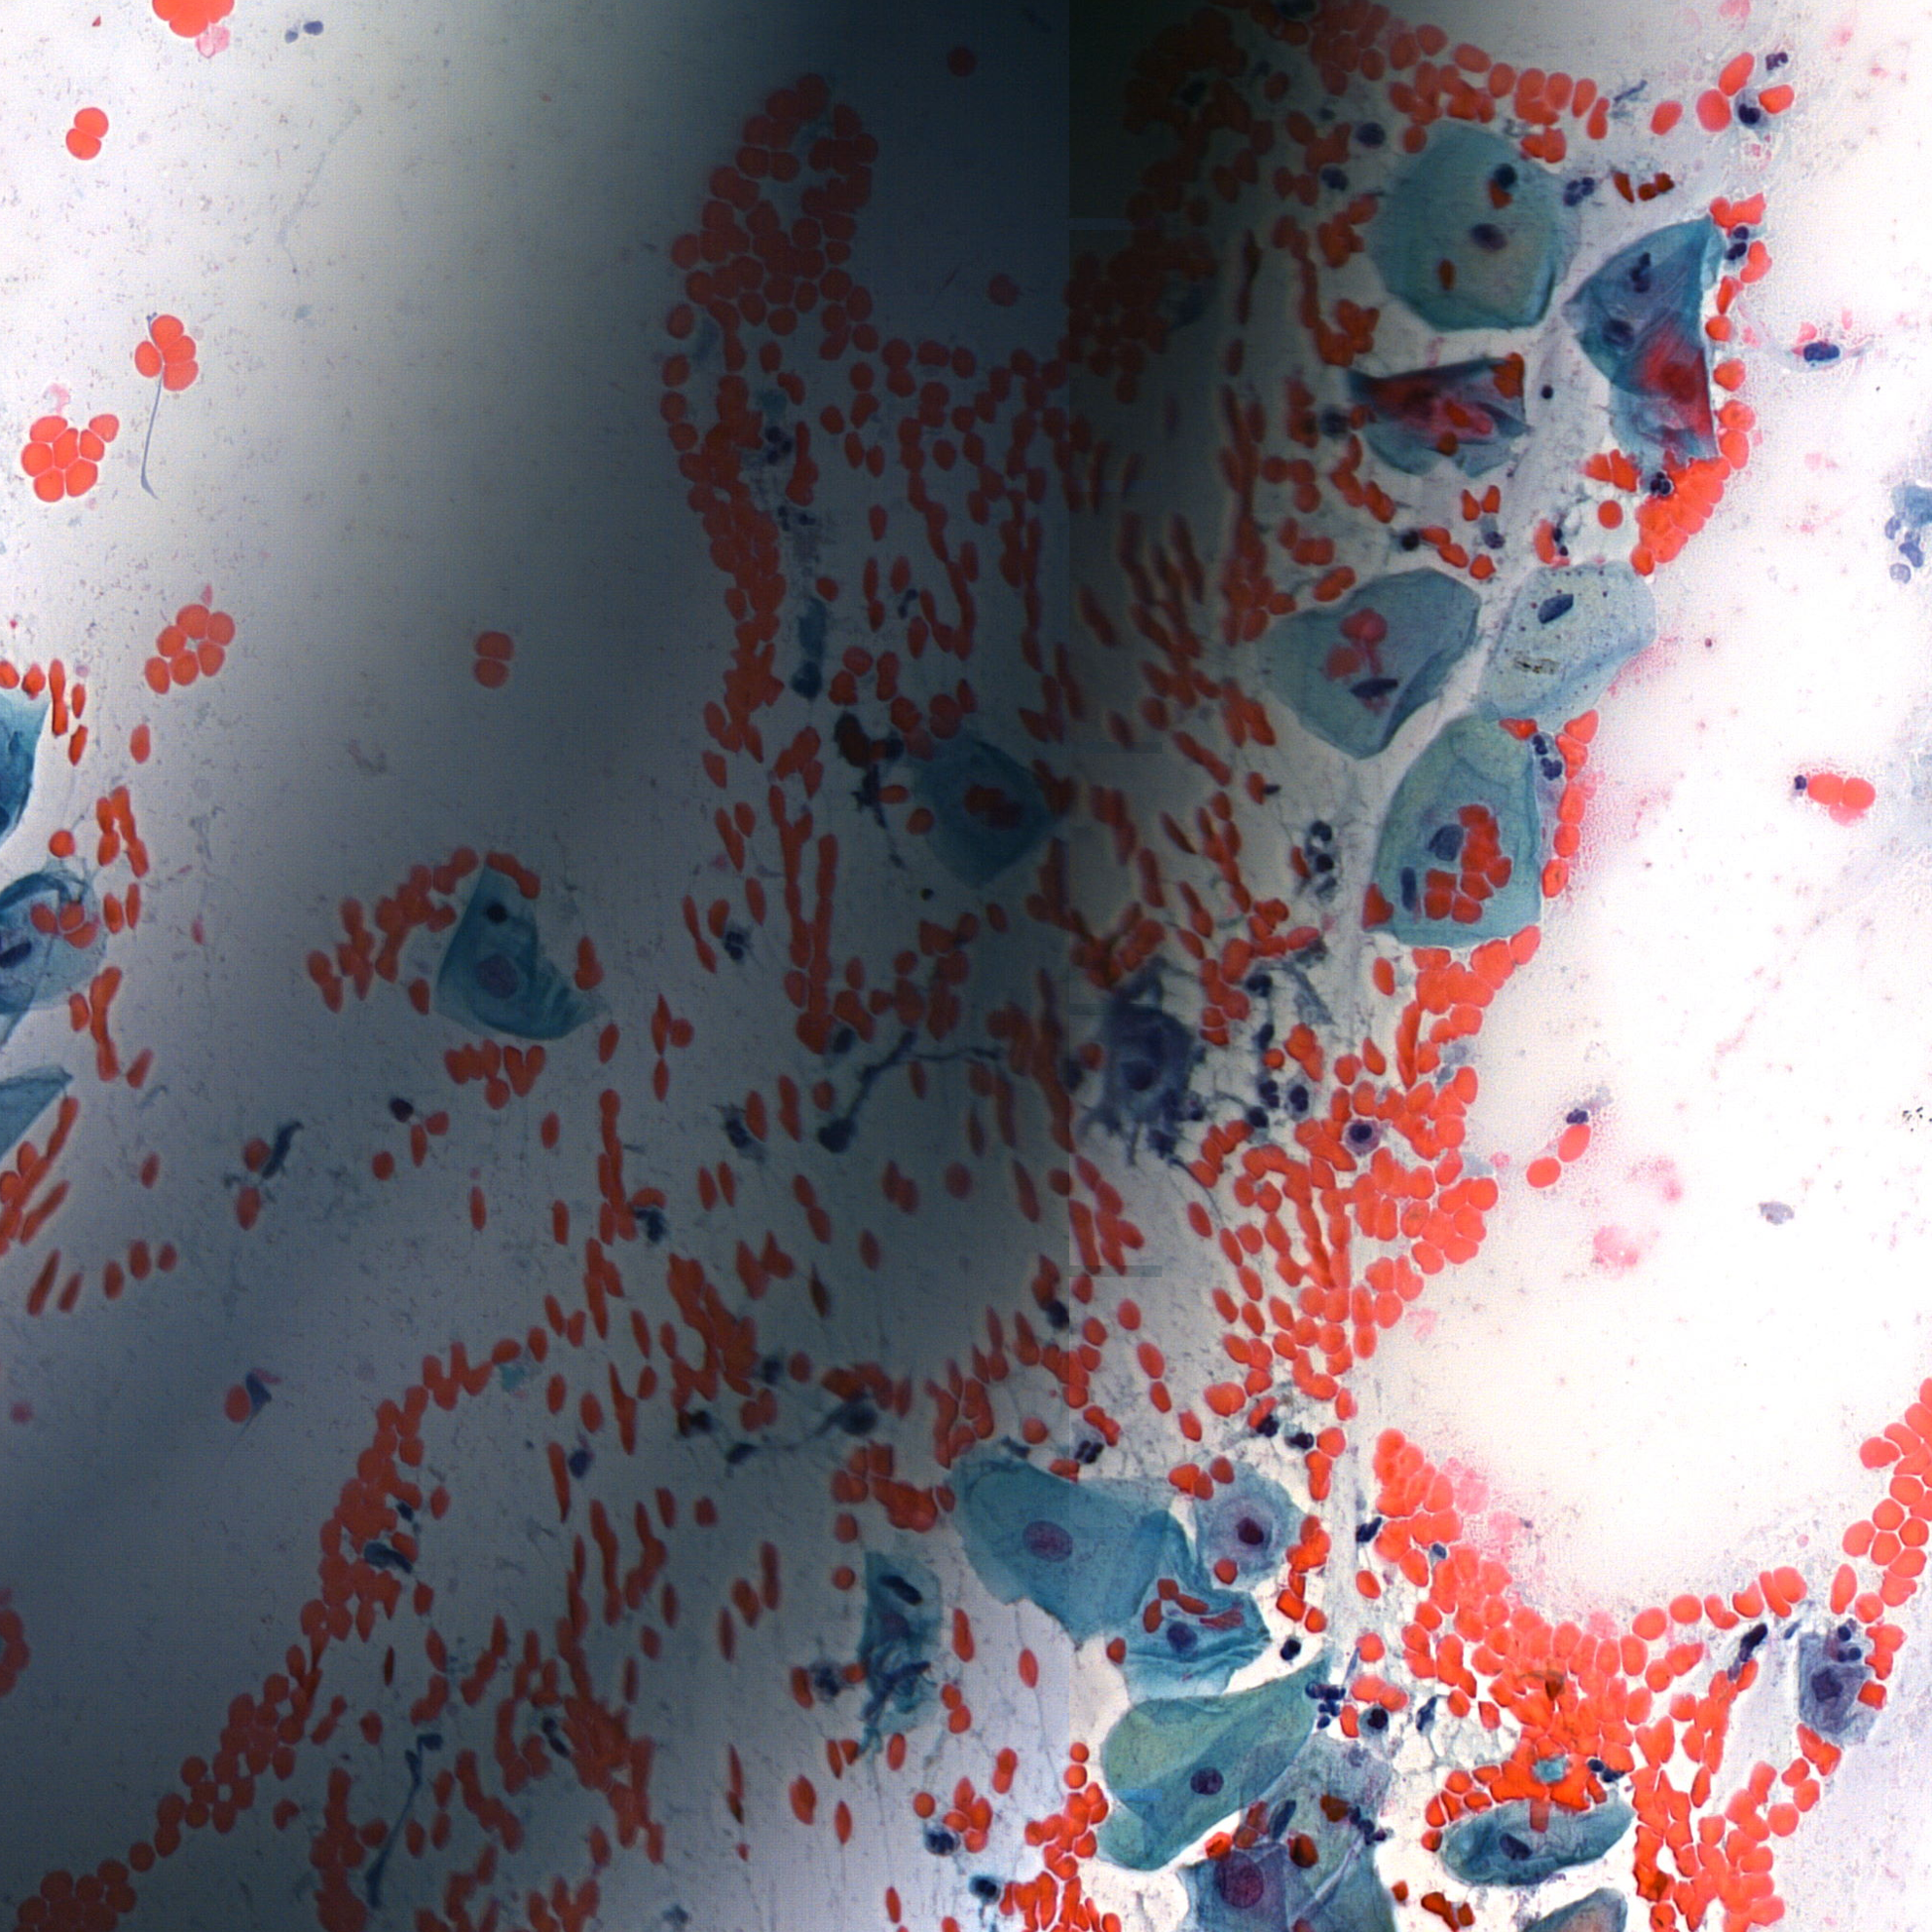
Conventional Pap smear, Papanicolaou stain, scanned with a 20x objective.
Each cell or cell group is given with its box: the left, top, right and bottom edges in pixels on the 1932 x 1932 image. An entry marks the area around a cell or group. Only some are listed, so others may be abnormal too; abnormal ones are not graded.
Epithelial cell abnormality: left=1415, top=486, right=1755, bottom=807; left=1176, top=487, right=1573, bottom=841